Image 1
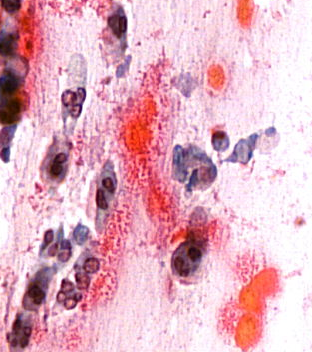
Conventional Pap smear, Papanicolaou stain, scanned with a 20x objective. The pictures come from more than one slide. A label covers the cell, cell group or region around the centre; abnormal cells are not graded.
Screening result: unsuitable for assessment
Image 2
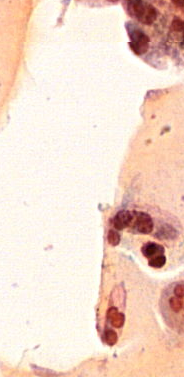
Screening result: abnormal cells (epithelial cell abnormality)
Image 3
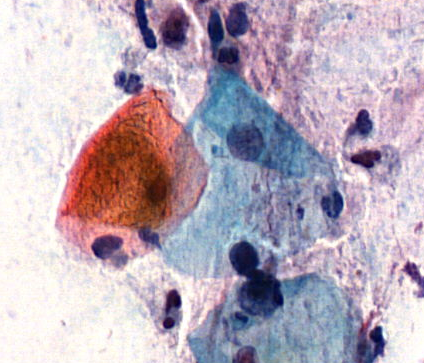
Screening result: normal cells (NILM)
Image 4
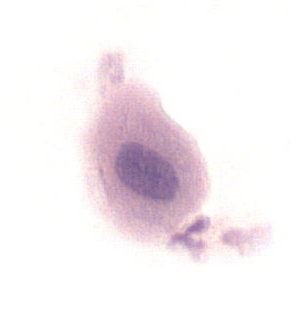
Screening result: abnormal cells (epithelial cell abnormality)
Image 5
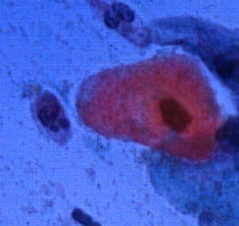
Screening result: unsuitable for assessment